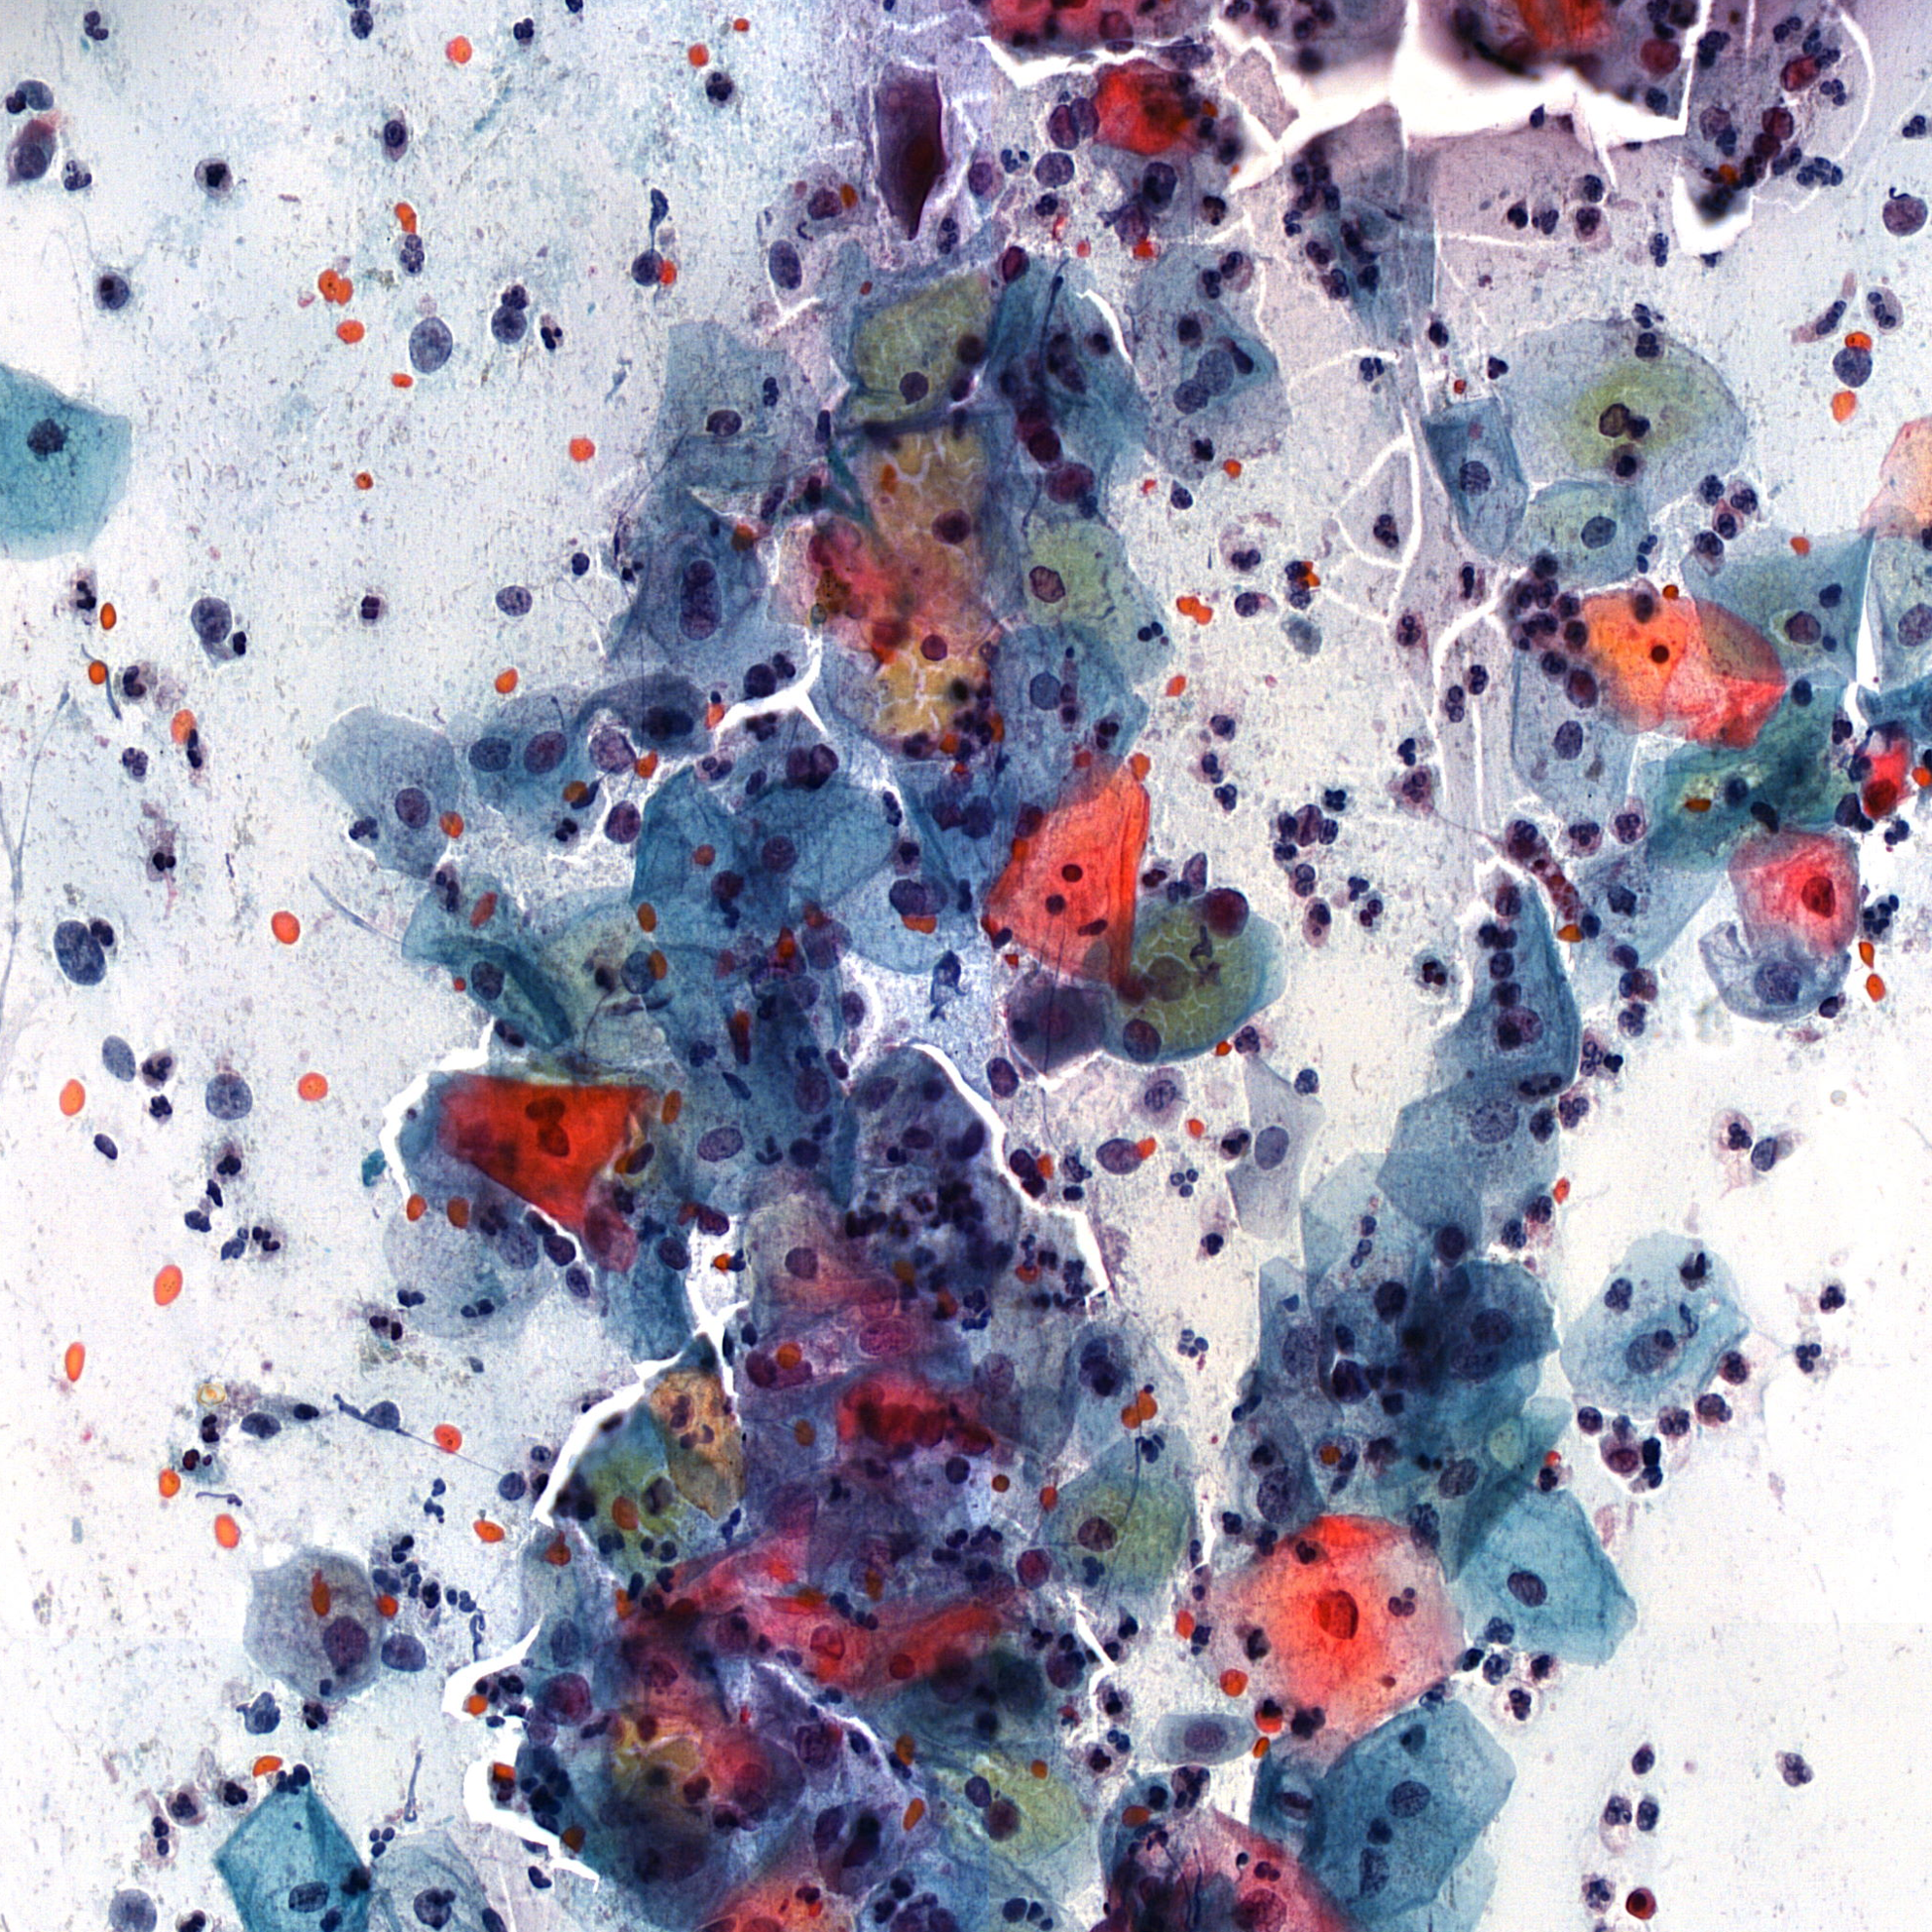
Digitized Pap smear, conventional preparation.
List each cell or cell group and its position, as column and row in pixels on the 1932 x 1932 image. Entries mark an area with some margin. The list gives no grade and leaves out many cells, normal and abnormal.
Abnormal epithelial cells: column 545, row 1161
Normal cells (NILM): column 1493, row 438; column 62, row 461; column 1911, row 475; column 915, row 625; column 1662, row 1321